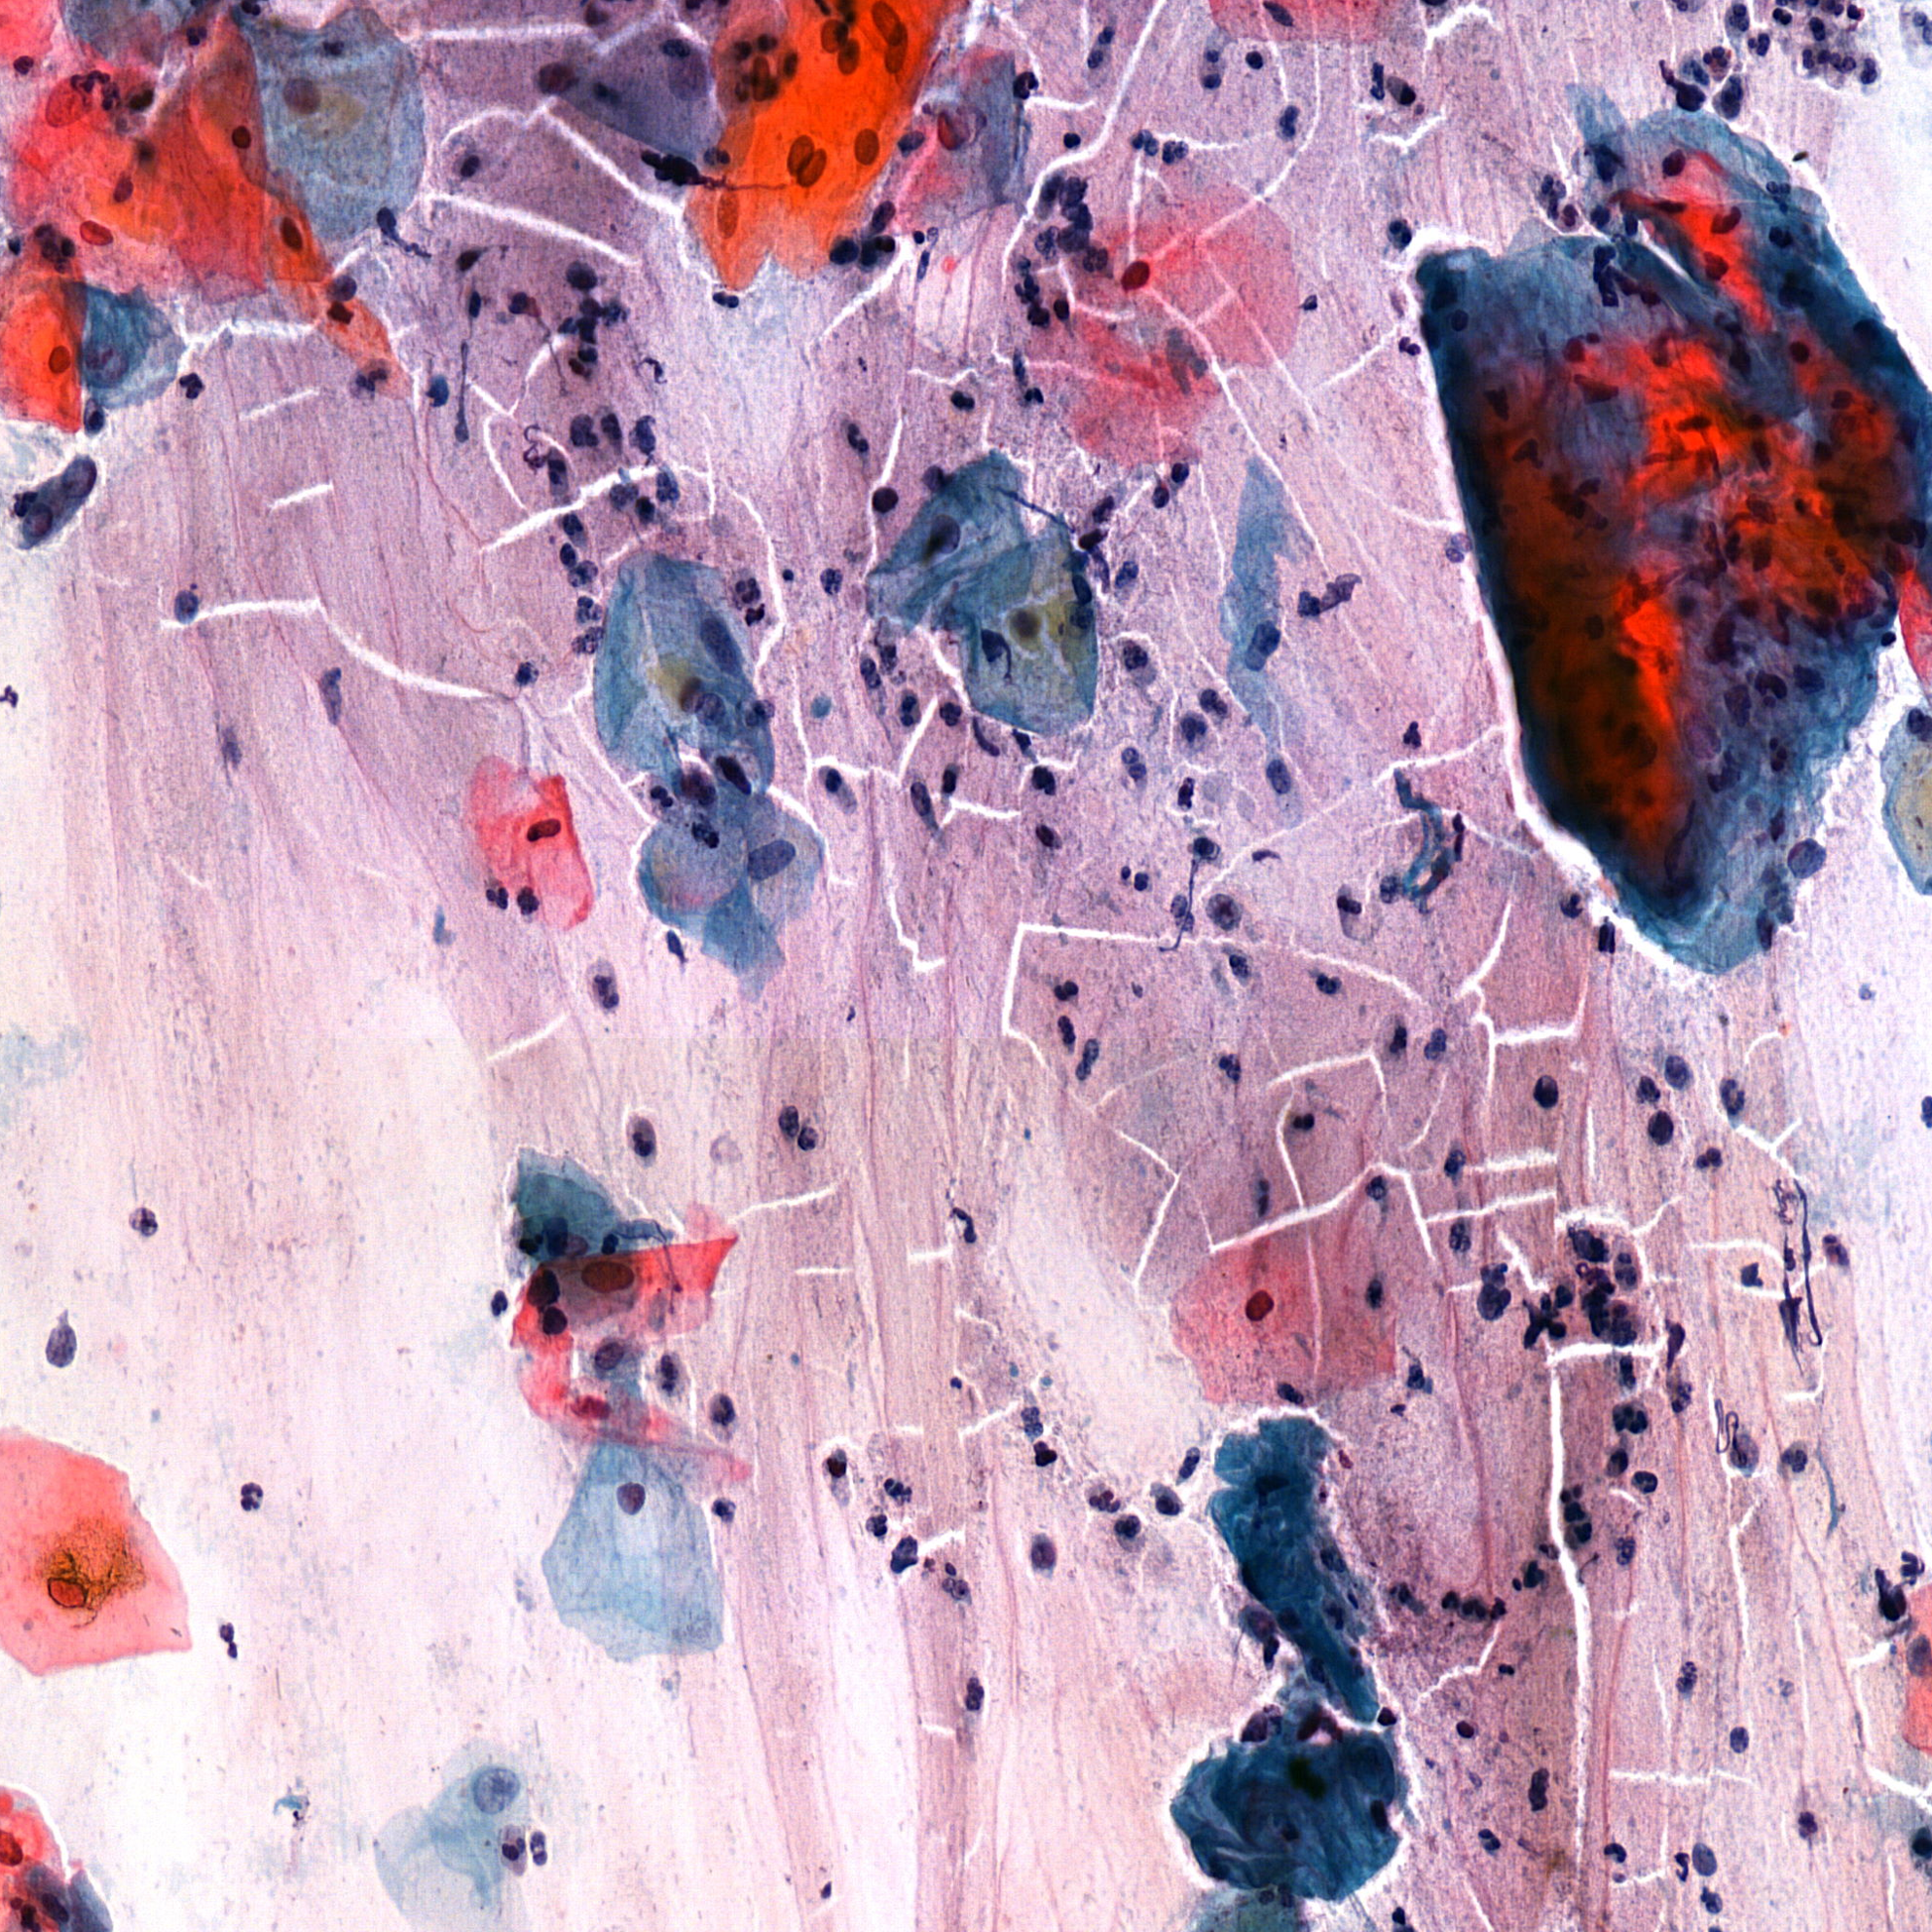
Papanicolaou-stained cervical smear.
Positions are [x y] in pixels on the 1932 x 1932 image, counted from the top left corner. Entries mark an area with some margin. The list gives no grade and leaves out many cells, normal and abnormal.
- [958 161]: normal cells (NILM)
- [332 167]: normal cells (NILM)
- [994 598]: normal cells (NILM)
- [499 780]: normal cells (NILM)
- [514 913]: normal cells (NILM)
- [1273 1498]: not interpretable
- [635 1536]: normal cells (NILM)
- [453 1851]: normal cells (NILM)